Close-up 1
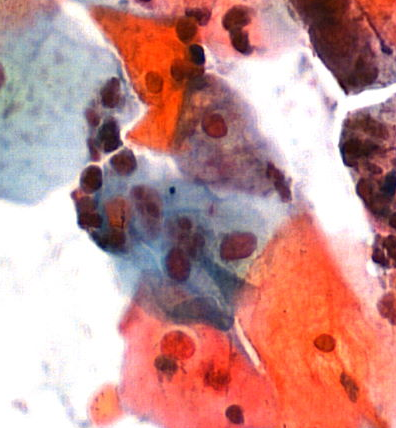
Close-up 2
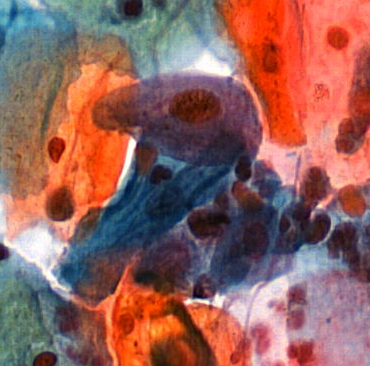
Papanicolaou-stained cervical smear.
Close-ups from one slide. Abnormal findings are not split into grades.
Close-up 1: normal cells (NILM)
Close-up 2: abnormal cells (epithelial cell abnormality)